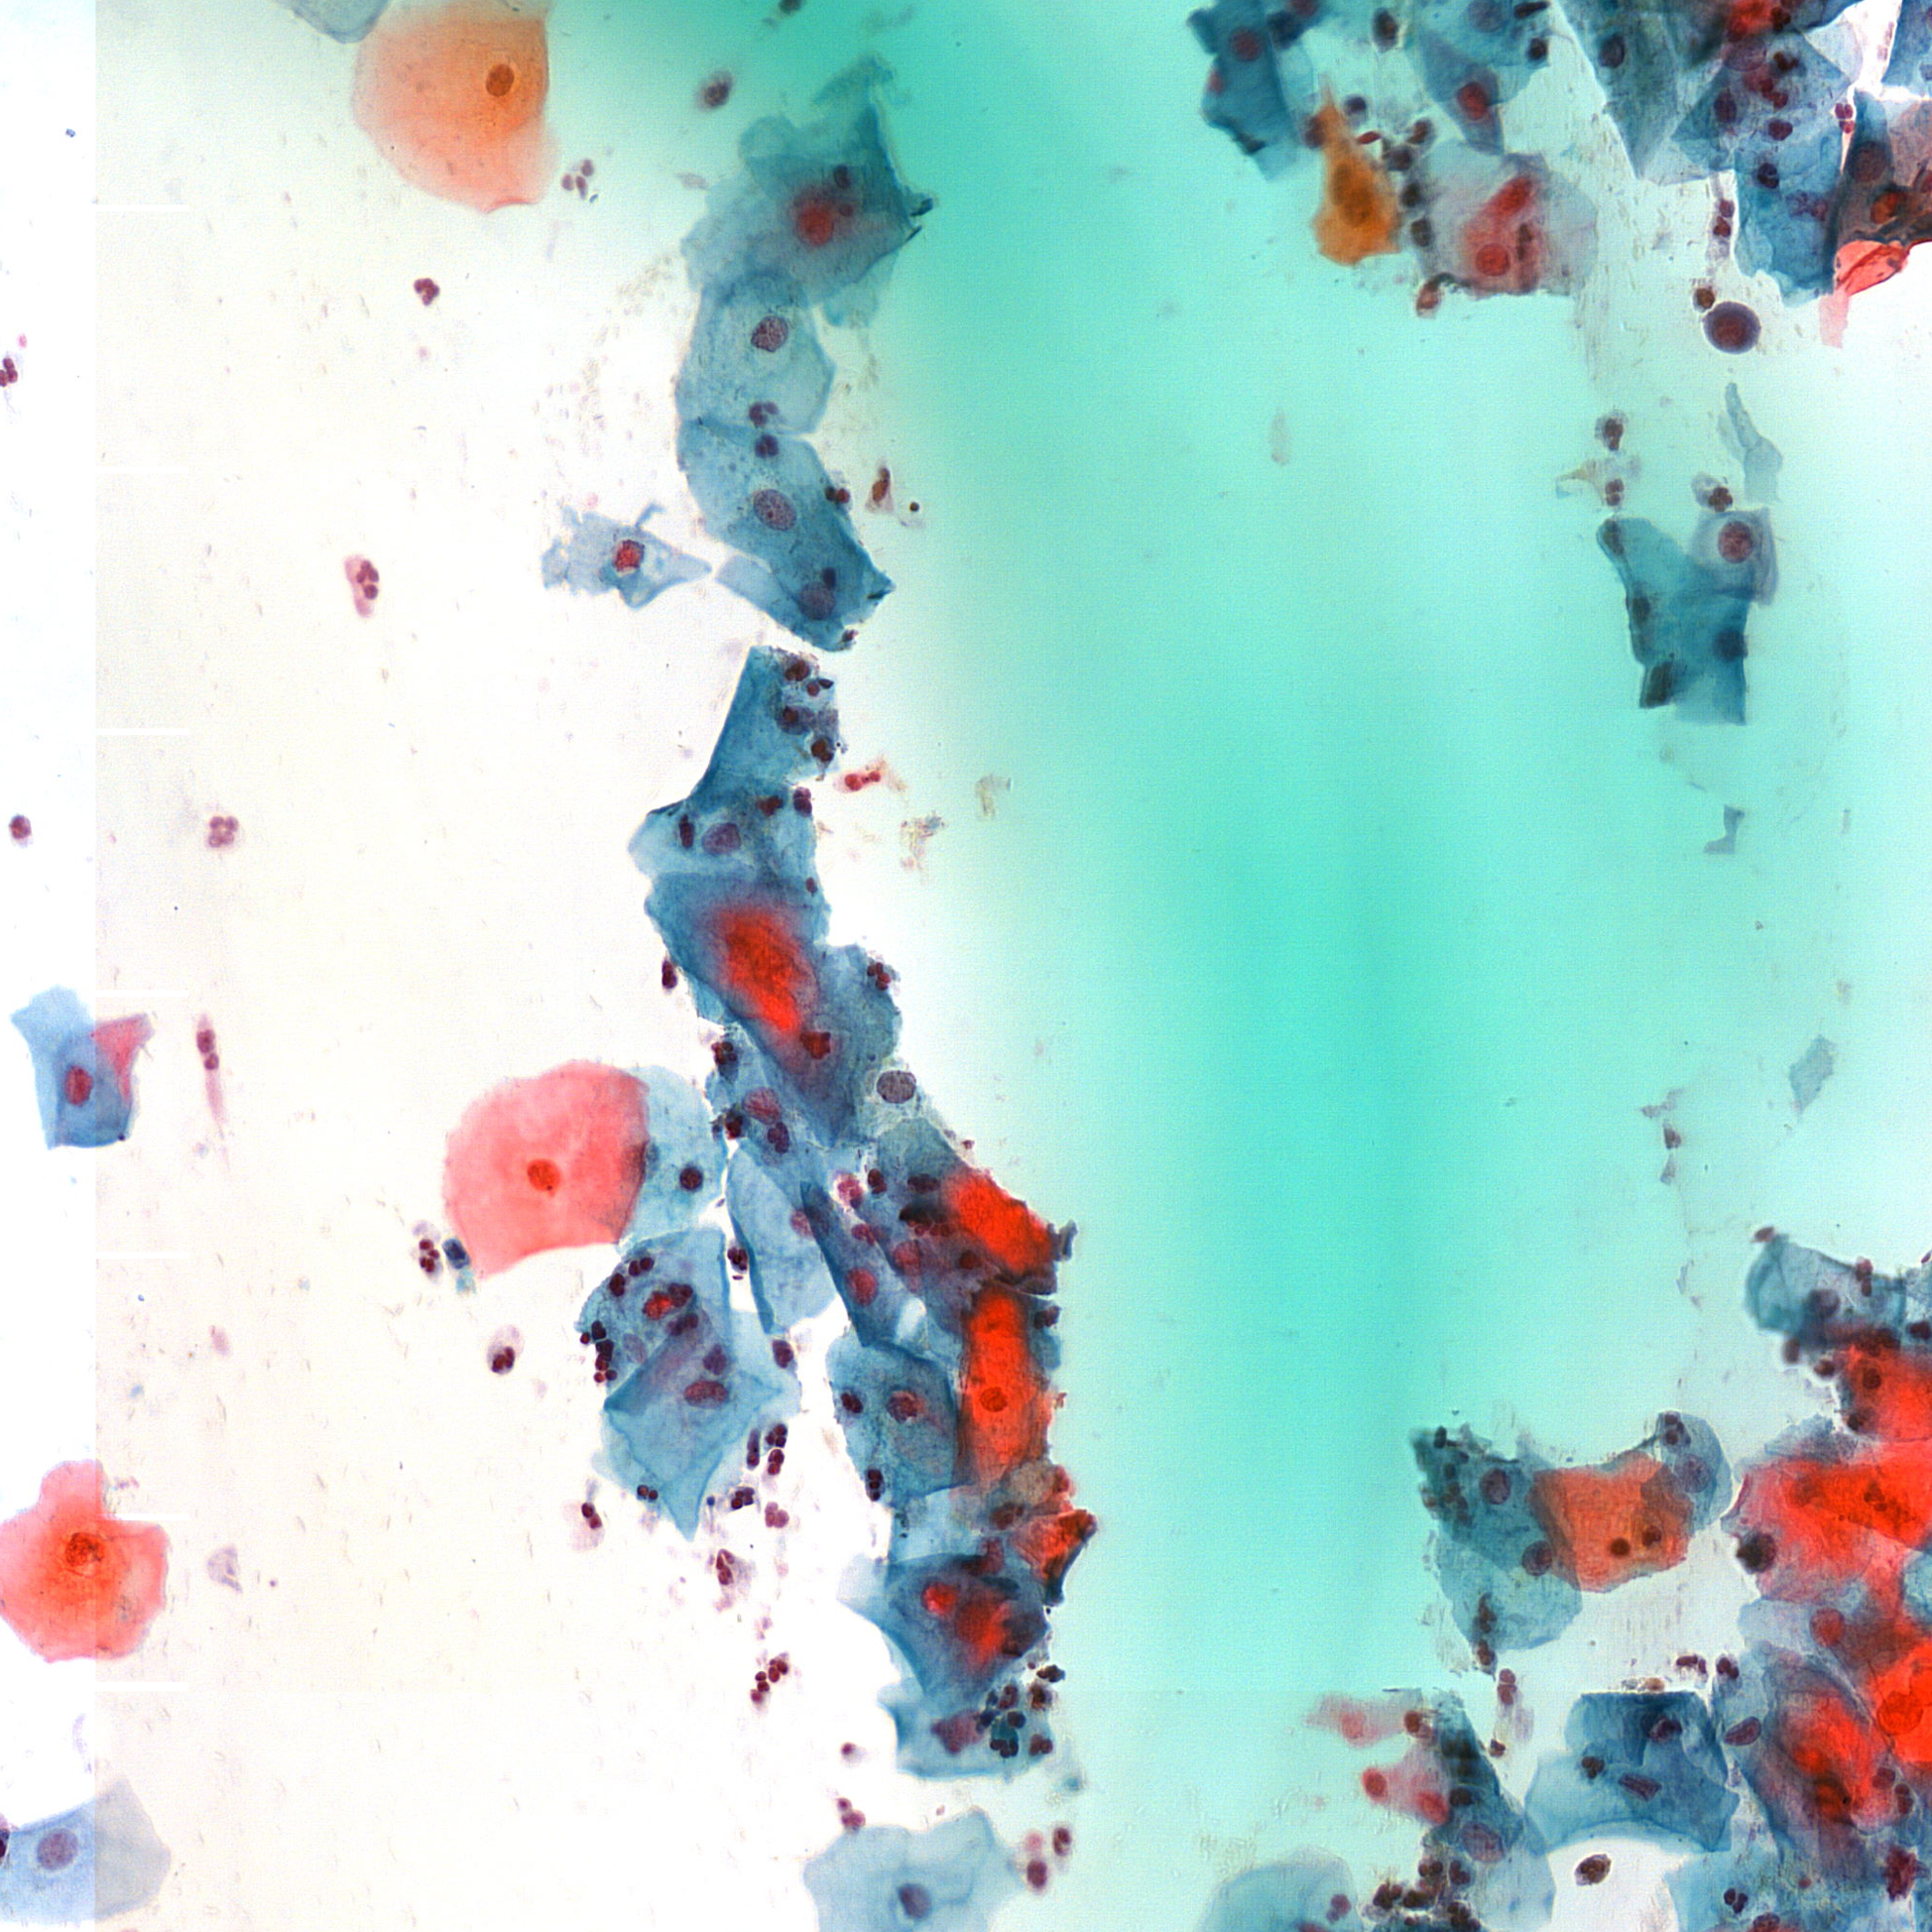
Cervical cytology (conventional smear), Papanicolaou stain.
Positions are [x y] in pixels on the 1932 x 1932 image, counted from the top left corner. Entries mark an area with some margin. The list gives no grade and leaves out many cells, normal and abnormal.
1. Normal cells (NILM): [465 130]
2. Normal cells (NILM): [562 1168]
3. Normal cells (NILM): [1508 1561]